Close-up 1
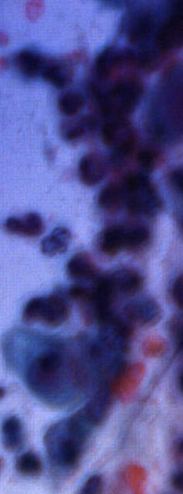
Digitized Pap smear, conventional preparation.
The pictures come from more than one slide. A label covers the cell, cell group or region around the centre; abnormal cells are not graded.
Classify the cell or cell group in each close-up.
Read as not interpretable.
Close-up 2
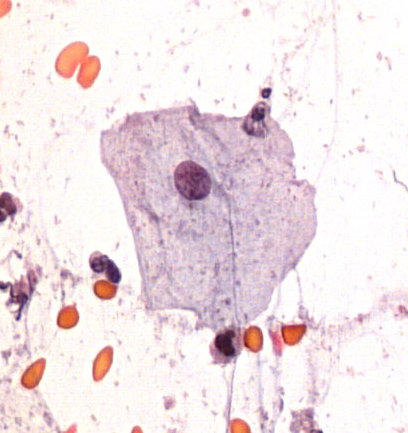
Read as negative for intraepithelial lesion or malignancy (NILM).
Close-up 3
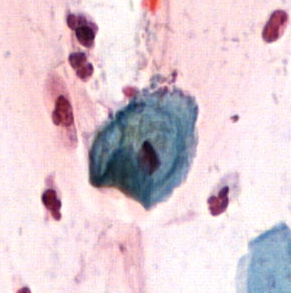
Interpretation: negative for intraepithelial lesion or malignancy (NILM).
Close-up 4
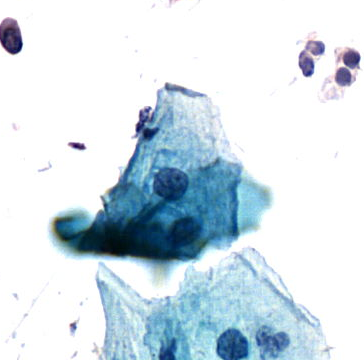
Seen here: negative for intraepithelial lesion or malignancy (NILM).
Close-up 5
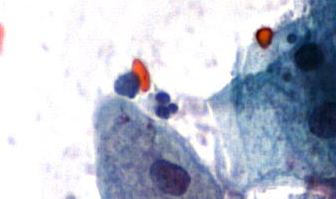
Seen here: abnormal epithelial cells.